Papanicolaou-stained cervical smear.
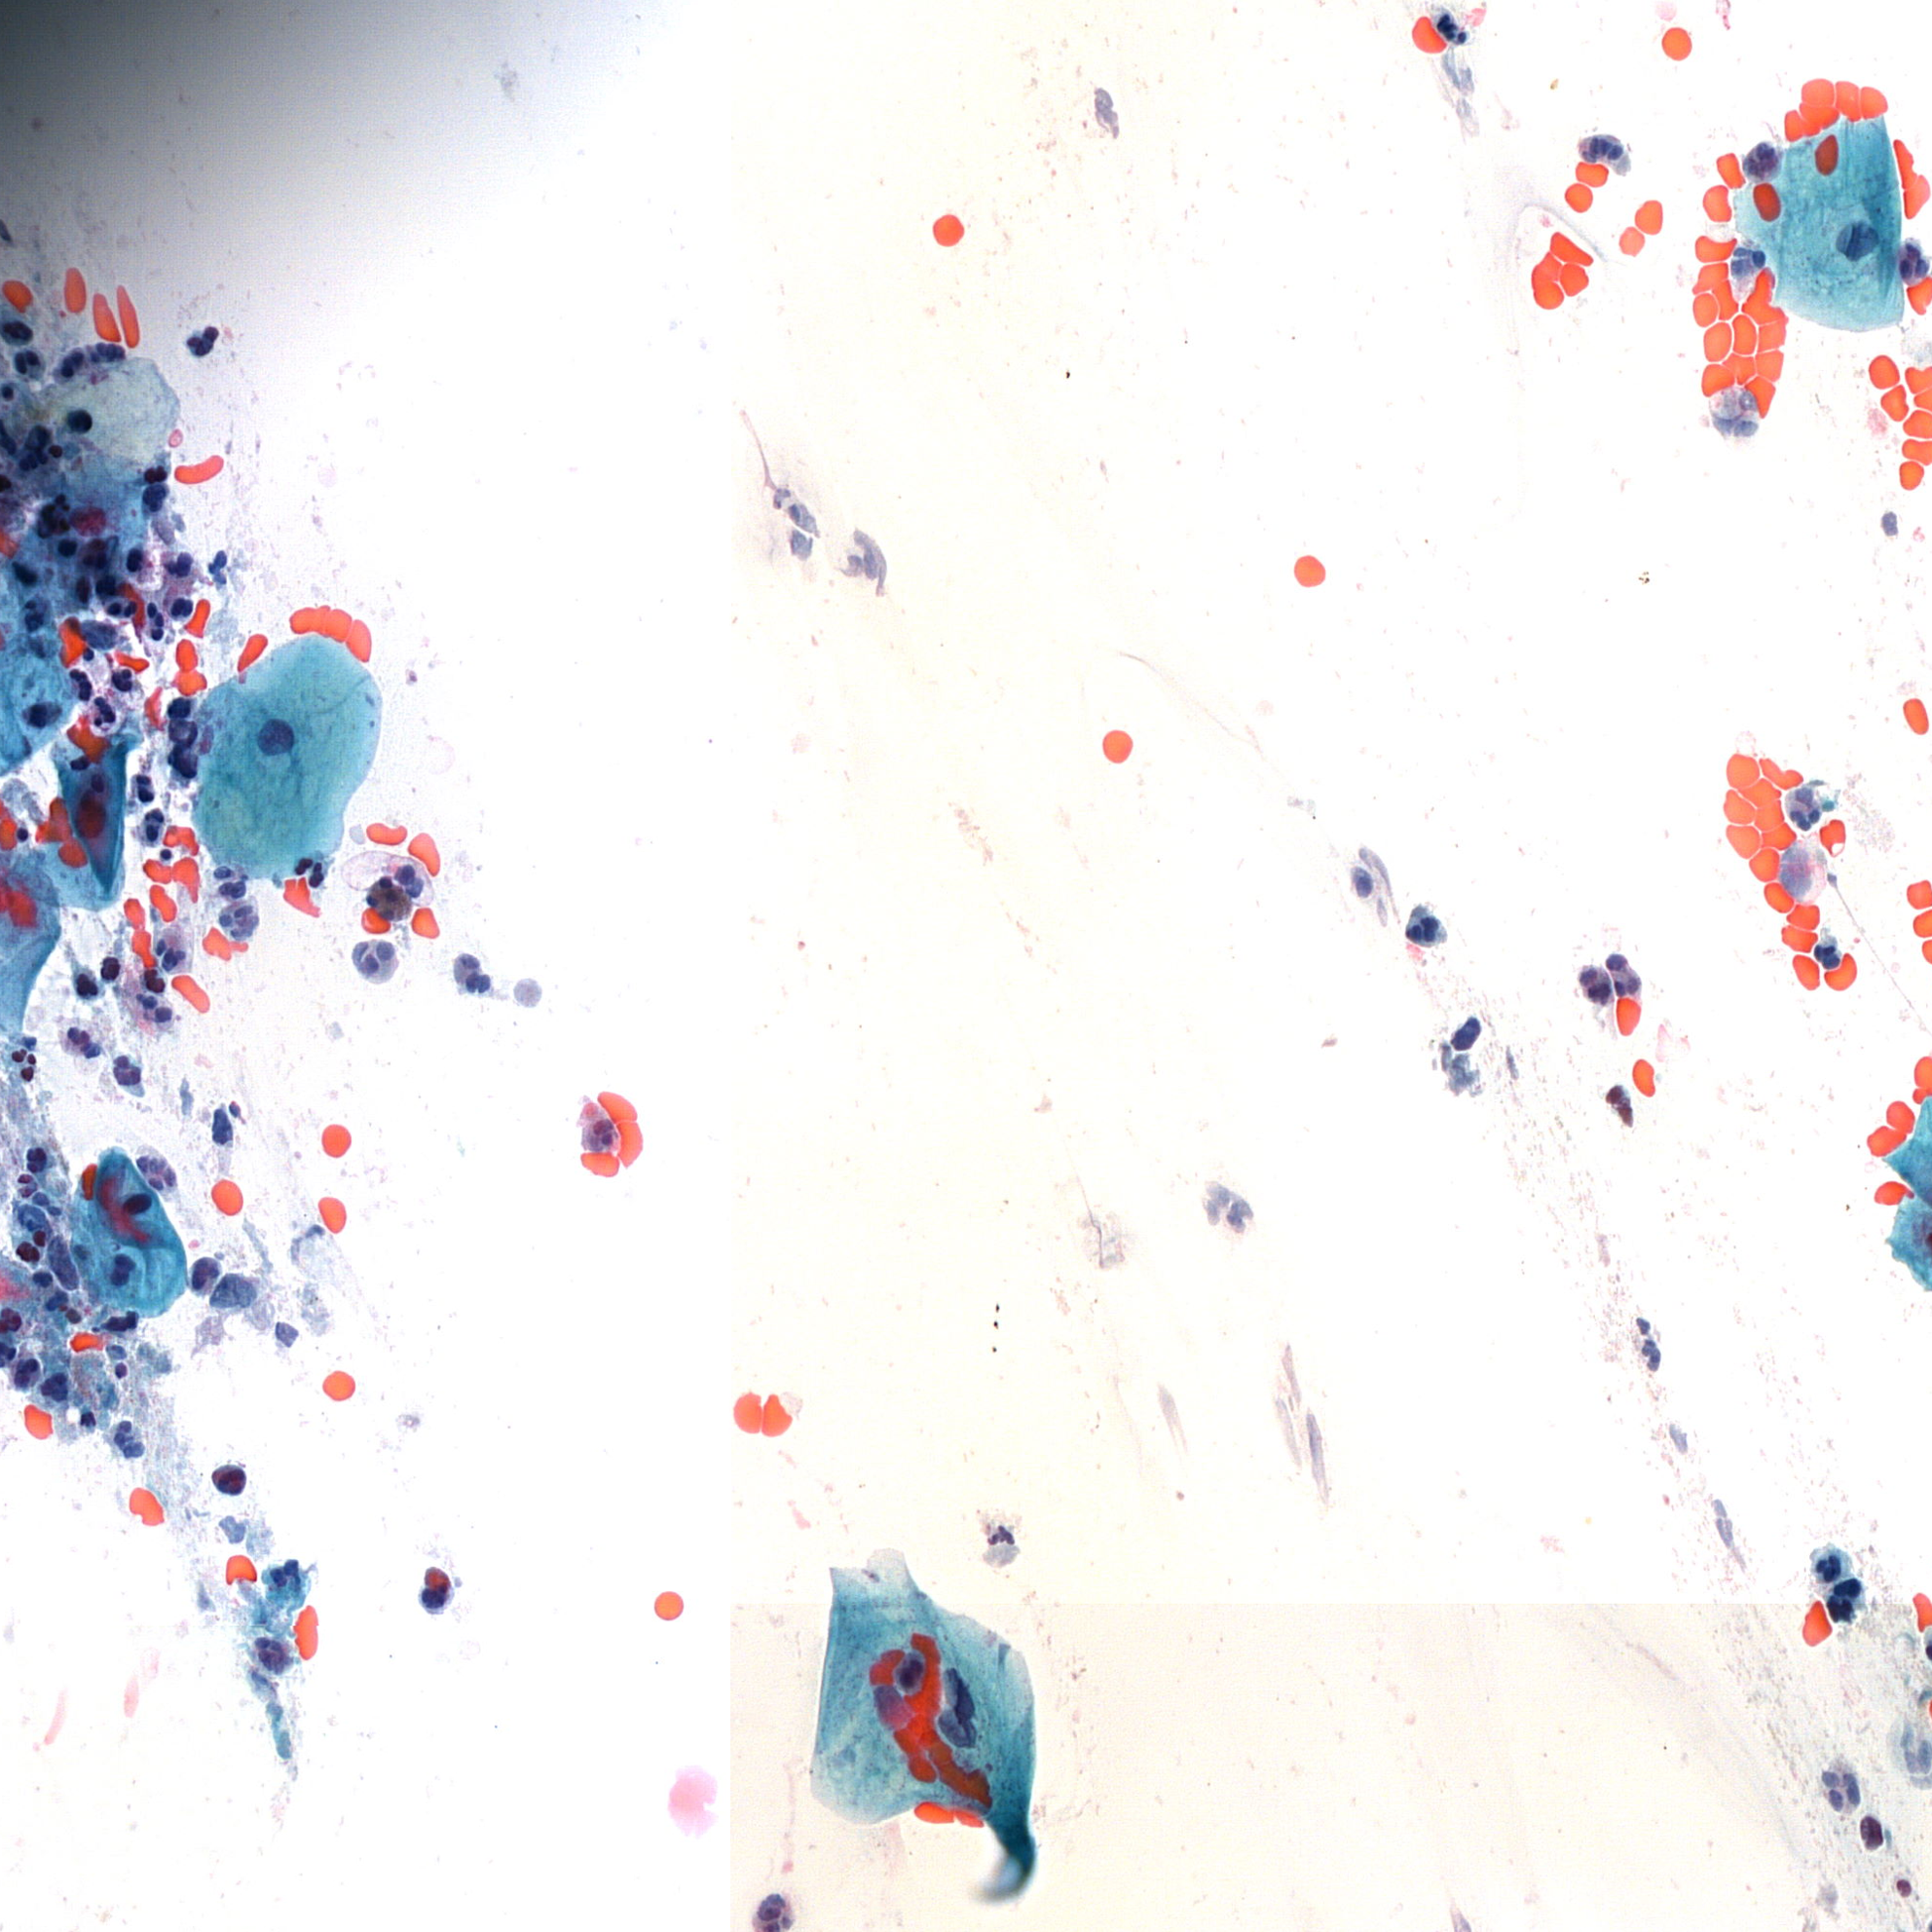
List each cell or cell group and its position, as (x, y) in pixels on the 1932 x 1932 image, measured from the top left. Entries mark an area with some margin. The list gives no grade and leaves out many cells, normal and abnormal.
- (1765, 270): normal cells (NILM)
- (34, 660): normal cells (NILM)
- (274, 764): normal cells (NILM)
- (118, 1240): normal cells (NILM)
- (920, 1699): abnormal cells (epithelial cell abnormality)